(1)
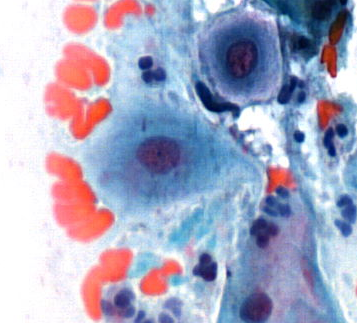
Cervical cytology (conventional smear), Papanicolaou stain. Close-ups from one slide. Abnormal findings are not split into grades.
No epithelial abnormality (NILM).
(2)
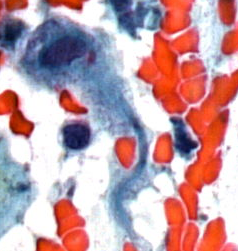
No epithelial abnormality (NILM).
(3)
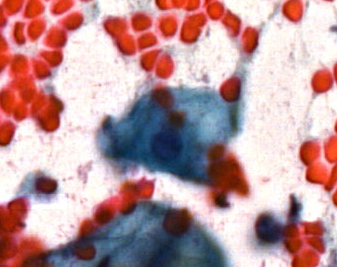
Interpretation: no epithelial abnormality (NILM).